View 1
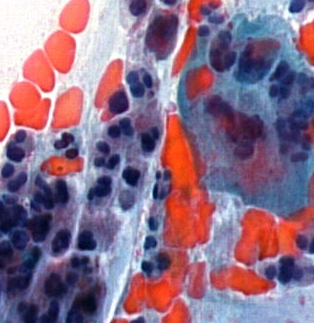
Conventional Pap smear, Papanicolaou stain, scanned with a 20x objective.
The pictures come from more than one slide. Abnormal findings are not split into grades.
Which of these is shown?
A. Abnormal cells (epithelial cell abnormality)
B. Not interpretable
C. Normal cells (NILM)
A. Abnormal cells (epithelial cell abnormality)
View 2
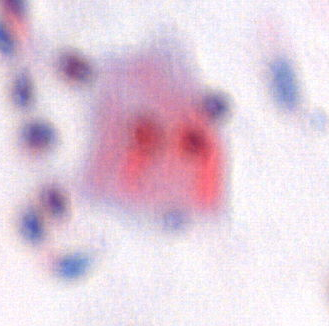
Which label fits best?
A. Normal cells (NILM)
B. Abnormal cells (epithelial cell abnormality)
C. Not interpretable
C. Not interpretable
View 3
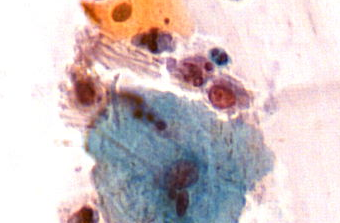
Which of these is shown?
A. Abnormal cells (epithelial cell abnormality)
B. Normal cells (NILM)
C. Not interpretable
B. Normal cells (NILM)